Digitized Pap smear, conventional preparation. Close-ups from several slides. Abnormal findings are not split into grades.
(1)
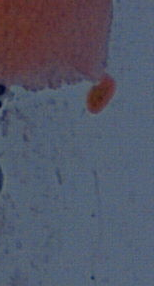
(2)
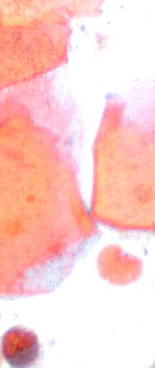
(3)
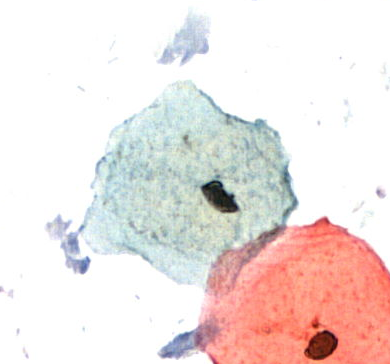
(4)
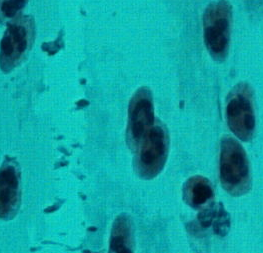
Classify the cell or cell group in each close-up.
Image 1: not interpretable
Image 2: not interpretable
Image 3: normal, NILM
Image 4: not interpretable